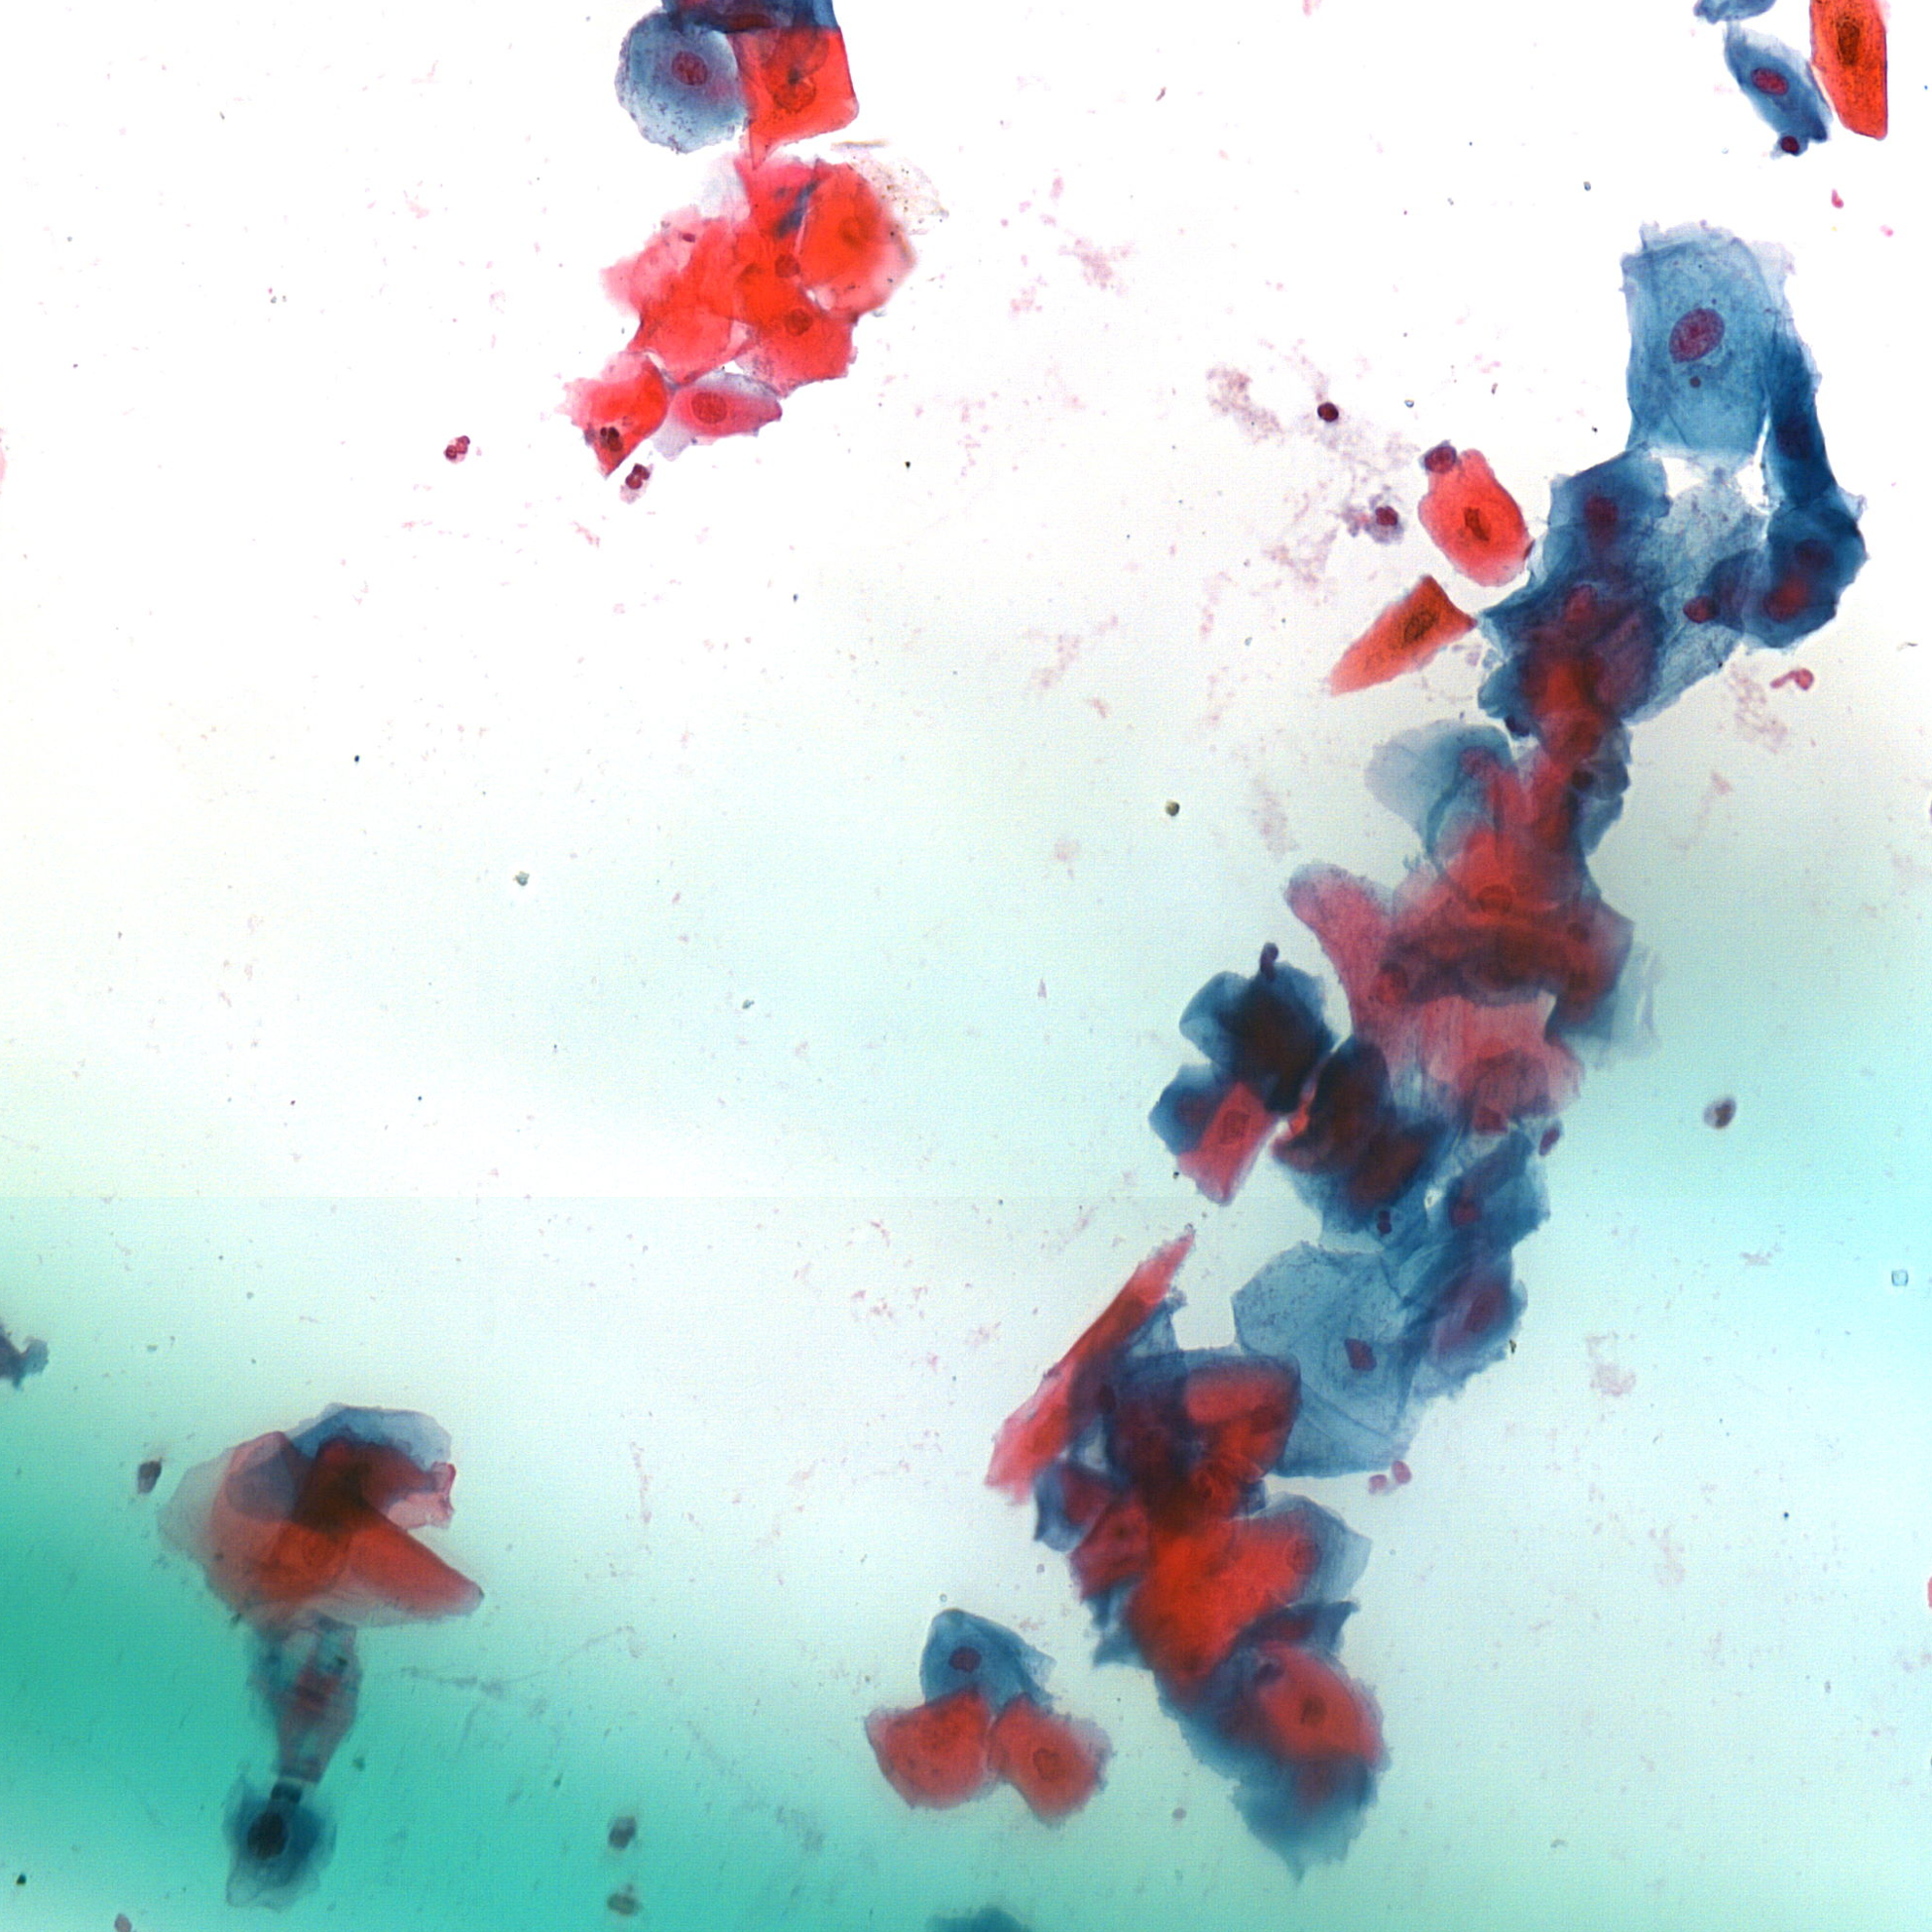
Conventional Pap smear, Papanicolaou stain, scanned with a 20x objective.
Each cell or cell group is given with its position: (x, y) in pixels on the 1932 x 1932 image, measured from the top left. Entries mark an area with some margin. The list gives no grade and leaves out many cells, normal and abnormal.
Negative for intraepithelial lesion or malignancy (NILM): (1378, 1345); (1100, 1384); (372, 1475); (1288, 1694); (988, 1712)
Unsuitable for assessment: (1238, 1028); (187, 1737)